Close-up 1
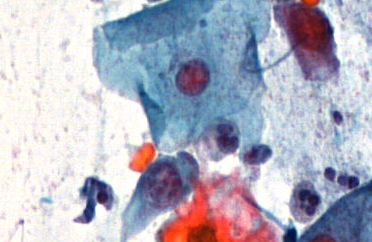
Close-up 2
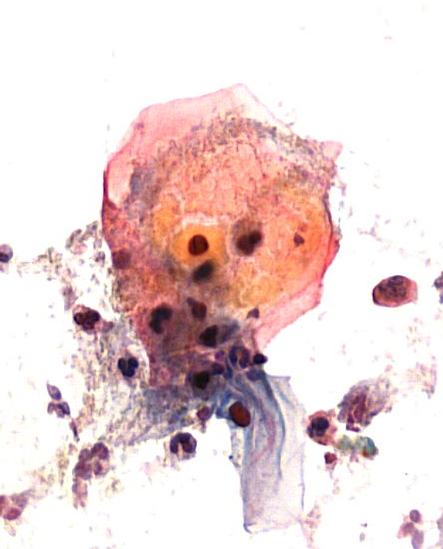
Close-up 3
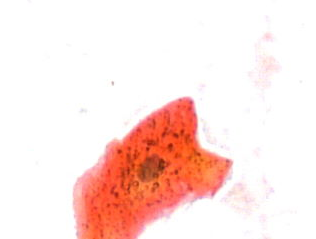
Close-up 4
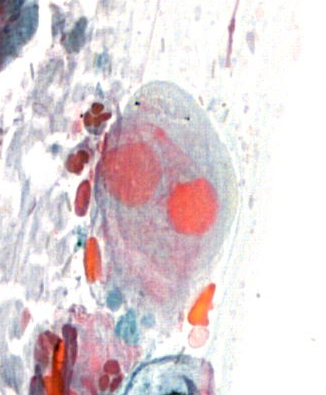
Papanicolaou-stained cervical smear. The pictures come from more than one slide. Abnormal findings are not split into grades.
Close-up 1: normal, NILM
Close-up 2: normal, NILM
Close-up 3: normal, NILM
Close-up 4: abnormal cells (epithelial cell abnormality)